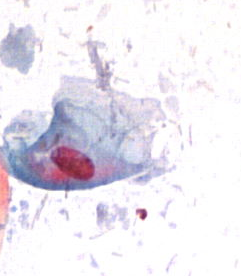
Conventional Pap smear, Papanicolaou stain, scanned with a 20x objective.
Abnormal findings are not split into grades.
{"screening_result": "normal cells (NILM)"}